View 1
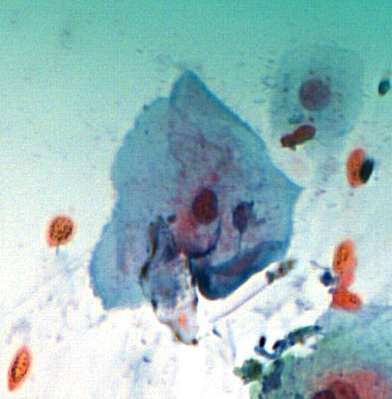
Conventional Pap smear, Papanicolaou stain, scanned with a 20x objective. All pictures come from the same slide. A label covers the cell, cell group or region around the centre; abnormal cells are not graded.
{"screening_result": "normal cells (NILM)"}
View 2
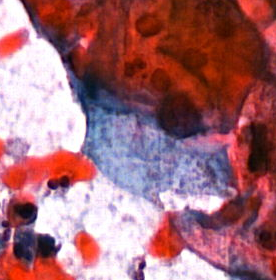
{"screening_result": "not interpretable"}
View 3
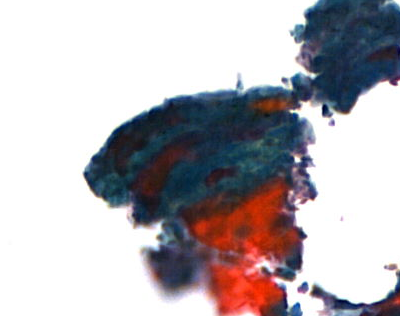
{"screening_result": "not interpretable"}